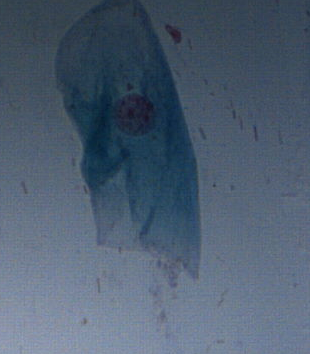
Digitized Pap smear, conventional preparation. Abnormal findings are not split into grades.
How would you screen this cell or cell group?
Seen here: no epithelial abnormality (NILM).